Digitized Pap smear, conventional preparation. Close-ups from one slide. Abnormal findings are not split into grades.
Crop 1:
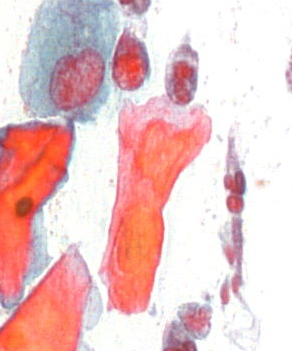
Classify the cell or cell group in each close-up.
Read as abnormal cells (epithelial cell abnormality).
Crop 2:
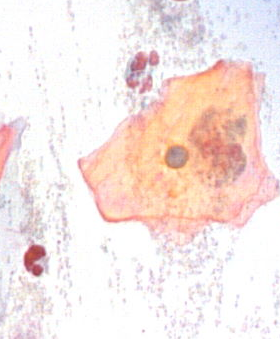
Interpretation: negative for intraepithelial lesion or malignancy (NILM).
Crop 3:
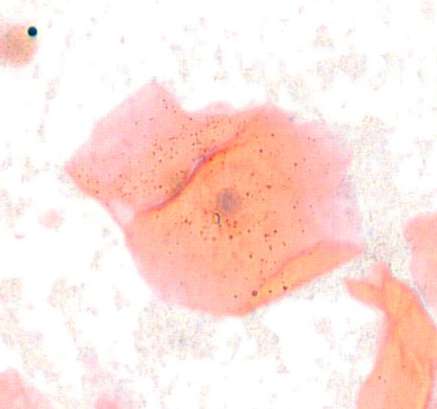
Seen here: not interpretable.
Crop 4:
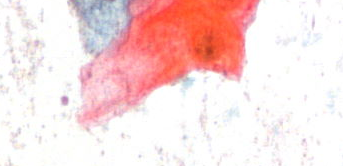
Not interpretable.